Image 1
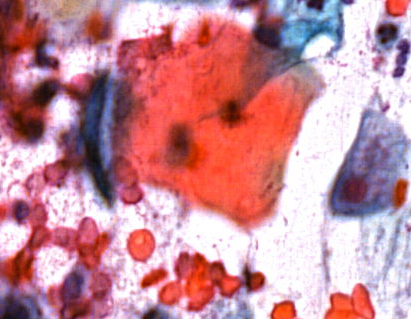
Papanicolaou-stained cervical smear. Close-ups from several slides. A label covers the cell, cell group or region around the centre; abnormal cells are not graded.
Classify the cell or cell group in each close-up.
Classified as not suitable for evaluation.
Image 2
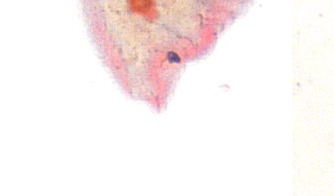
Interpretation: not suitable for evaluation.
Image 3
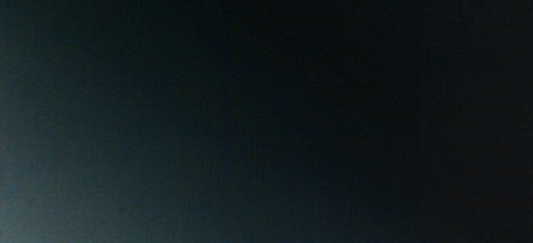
Classified as not suitable for evaluation.
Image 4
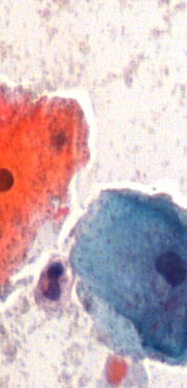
Classified as negative for intraepithelial lesion or malignancy (NILM).
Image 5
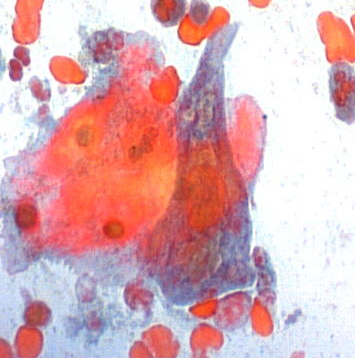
Seen here: not suitable for evaluation.